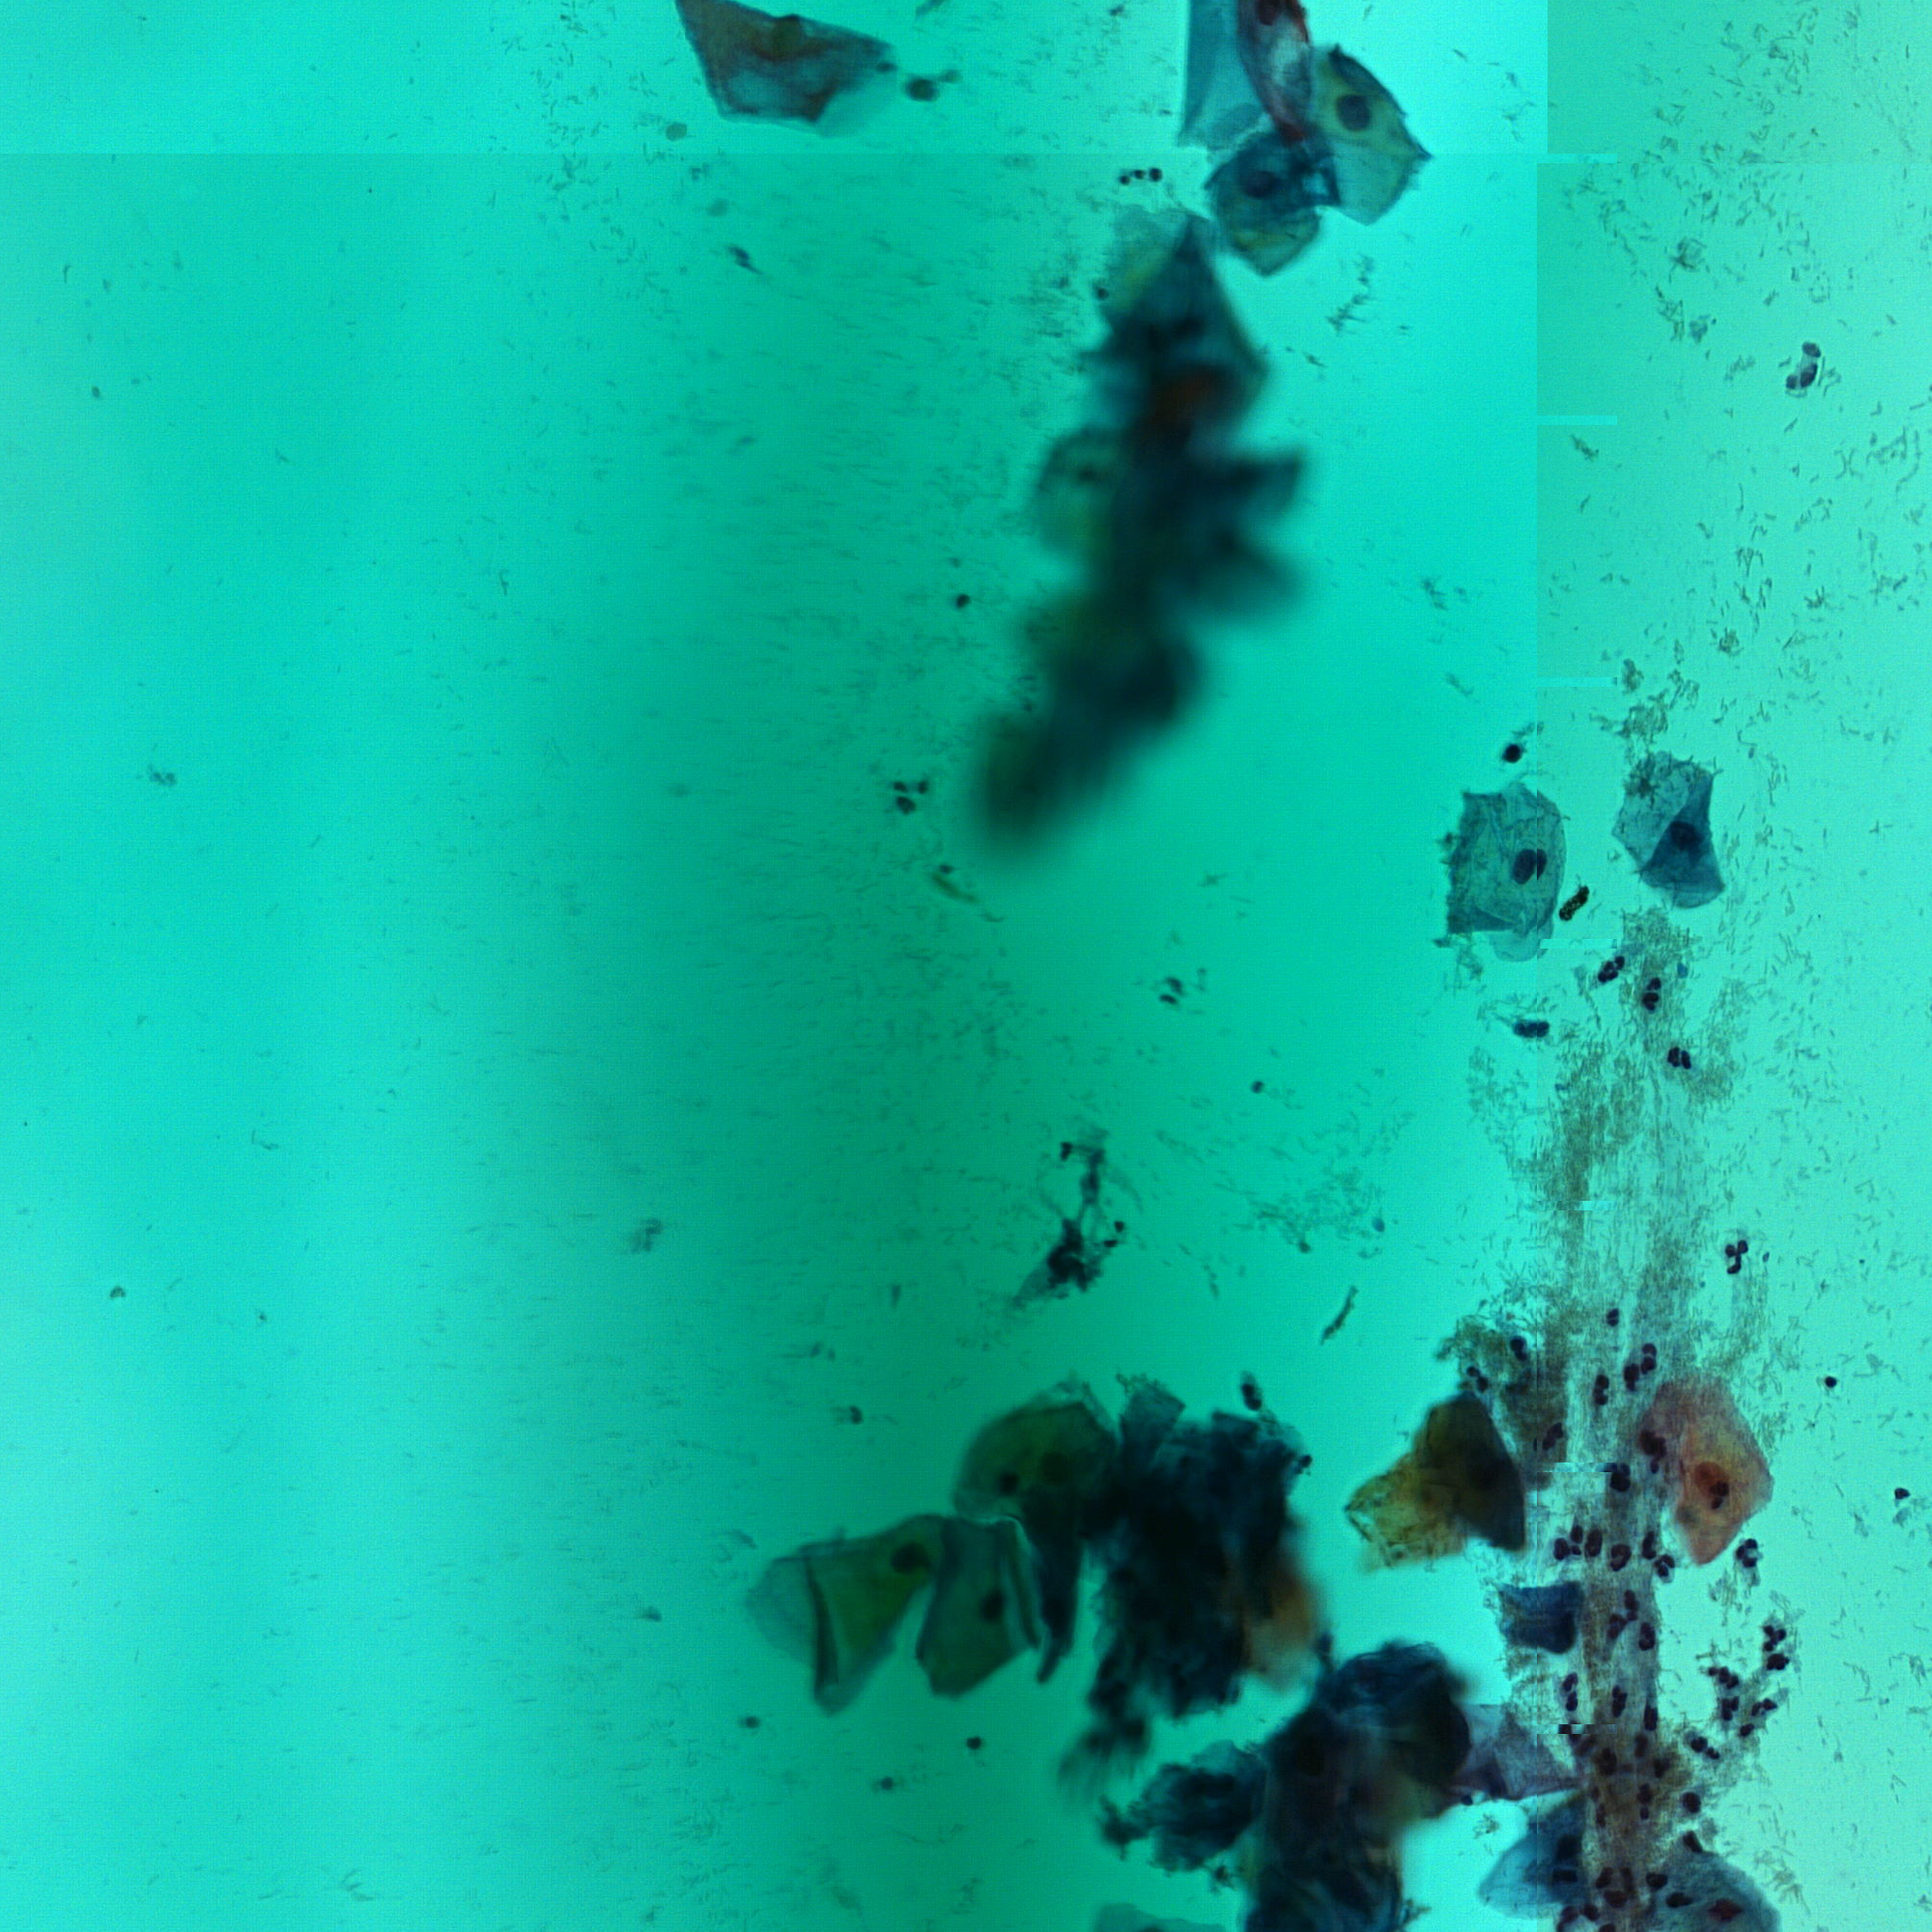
Cervical cytology (conventional smear), Papanicolaou stain.
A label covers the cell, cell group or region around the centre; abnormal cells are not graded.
Screening result: not interpretable